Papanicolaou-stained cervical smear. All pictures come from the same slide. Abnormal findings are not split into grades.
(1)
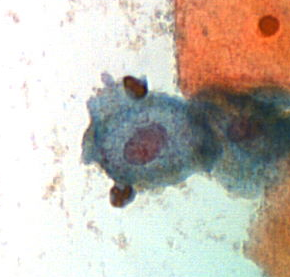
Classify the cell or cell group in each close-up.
Read as abnormal cells (epithelial cell abnormality).
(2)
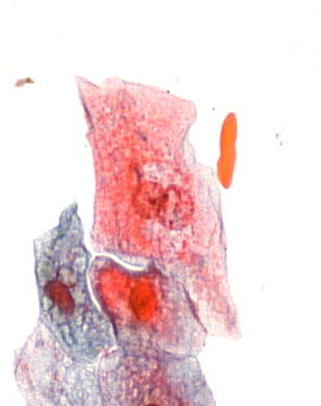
Seen here: abnormal cells (epithelial cell abnormality).
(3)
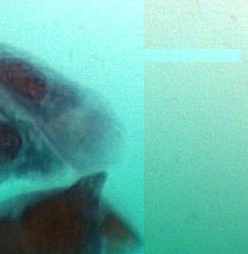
Seen here: abnormal cells (epithelial cell abnormality).